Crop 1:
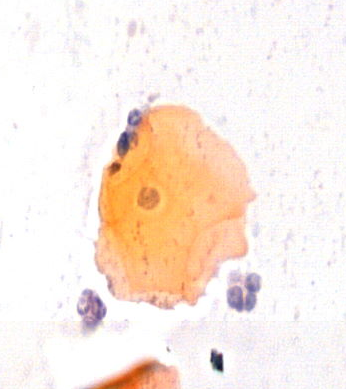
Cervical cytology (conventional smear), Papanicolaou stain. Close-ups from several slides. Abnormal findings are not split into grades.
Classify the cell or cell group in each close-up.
Normal cells (NILM).
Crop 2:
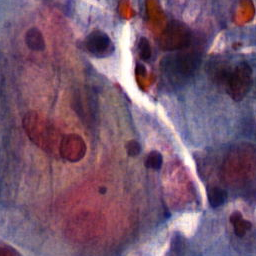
Normal cells (NILM).
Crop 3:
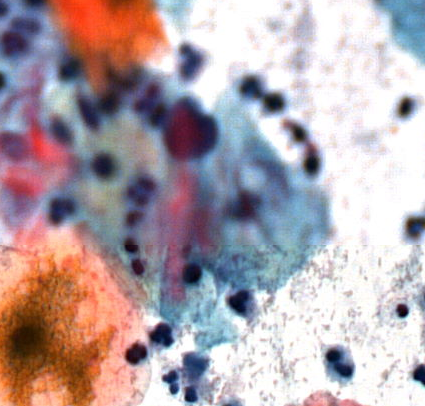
Classified as unsuitable for assessment.
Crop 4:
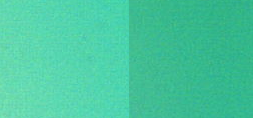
Classified as unsuitable for assessment.